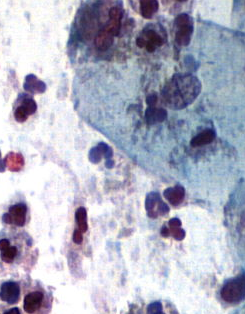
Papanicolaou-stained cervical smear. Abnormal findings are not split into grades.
Classified as negative for intraepithelial lesion or malignancy (NILM).